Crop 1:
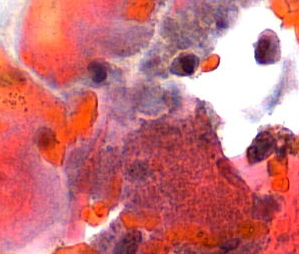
Digitized Pap smear, conventional preparation.
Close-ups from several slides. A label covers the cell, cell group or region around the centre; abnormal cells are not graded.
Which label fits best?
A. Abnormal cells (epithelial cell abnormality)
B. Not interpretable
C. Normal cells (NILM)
B. Not interpretable
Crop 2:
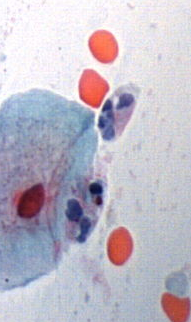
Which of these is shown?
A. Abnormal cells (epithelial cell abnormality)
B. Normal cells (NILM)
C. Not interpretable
B. Normal cells (NILM)